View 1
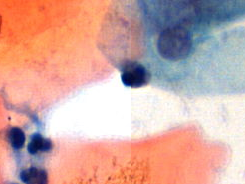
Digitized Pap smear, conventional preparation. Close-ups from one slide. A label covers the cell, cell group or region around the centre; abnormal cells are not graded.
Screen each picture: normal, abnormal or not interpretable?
Interpretation: no epithelial abnormality (NILM).
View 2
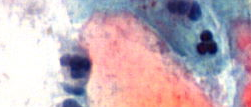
Seen here: abnormal epithelial cells.
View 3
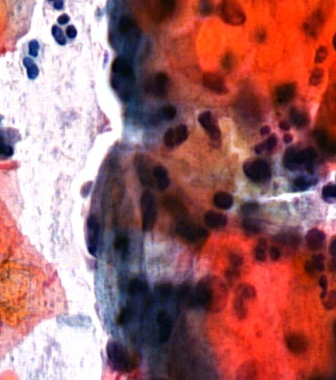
Classified as not suitable for evaluation.
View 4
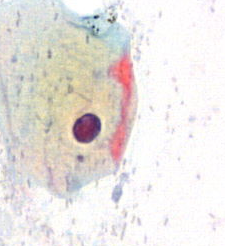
Seen here: no epithelial abnormality (NILM).
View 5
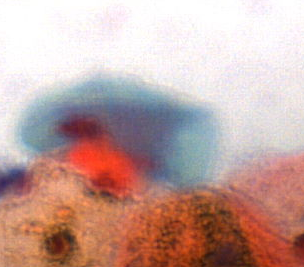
Seen here: not suitable for evaluation.
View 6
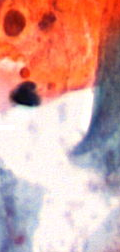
Interpretation: not suitable for evaluation.